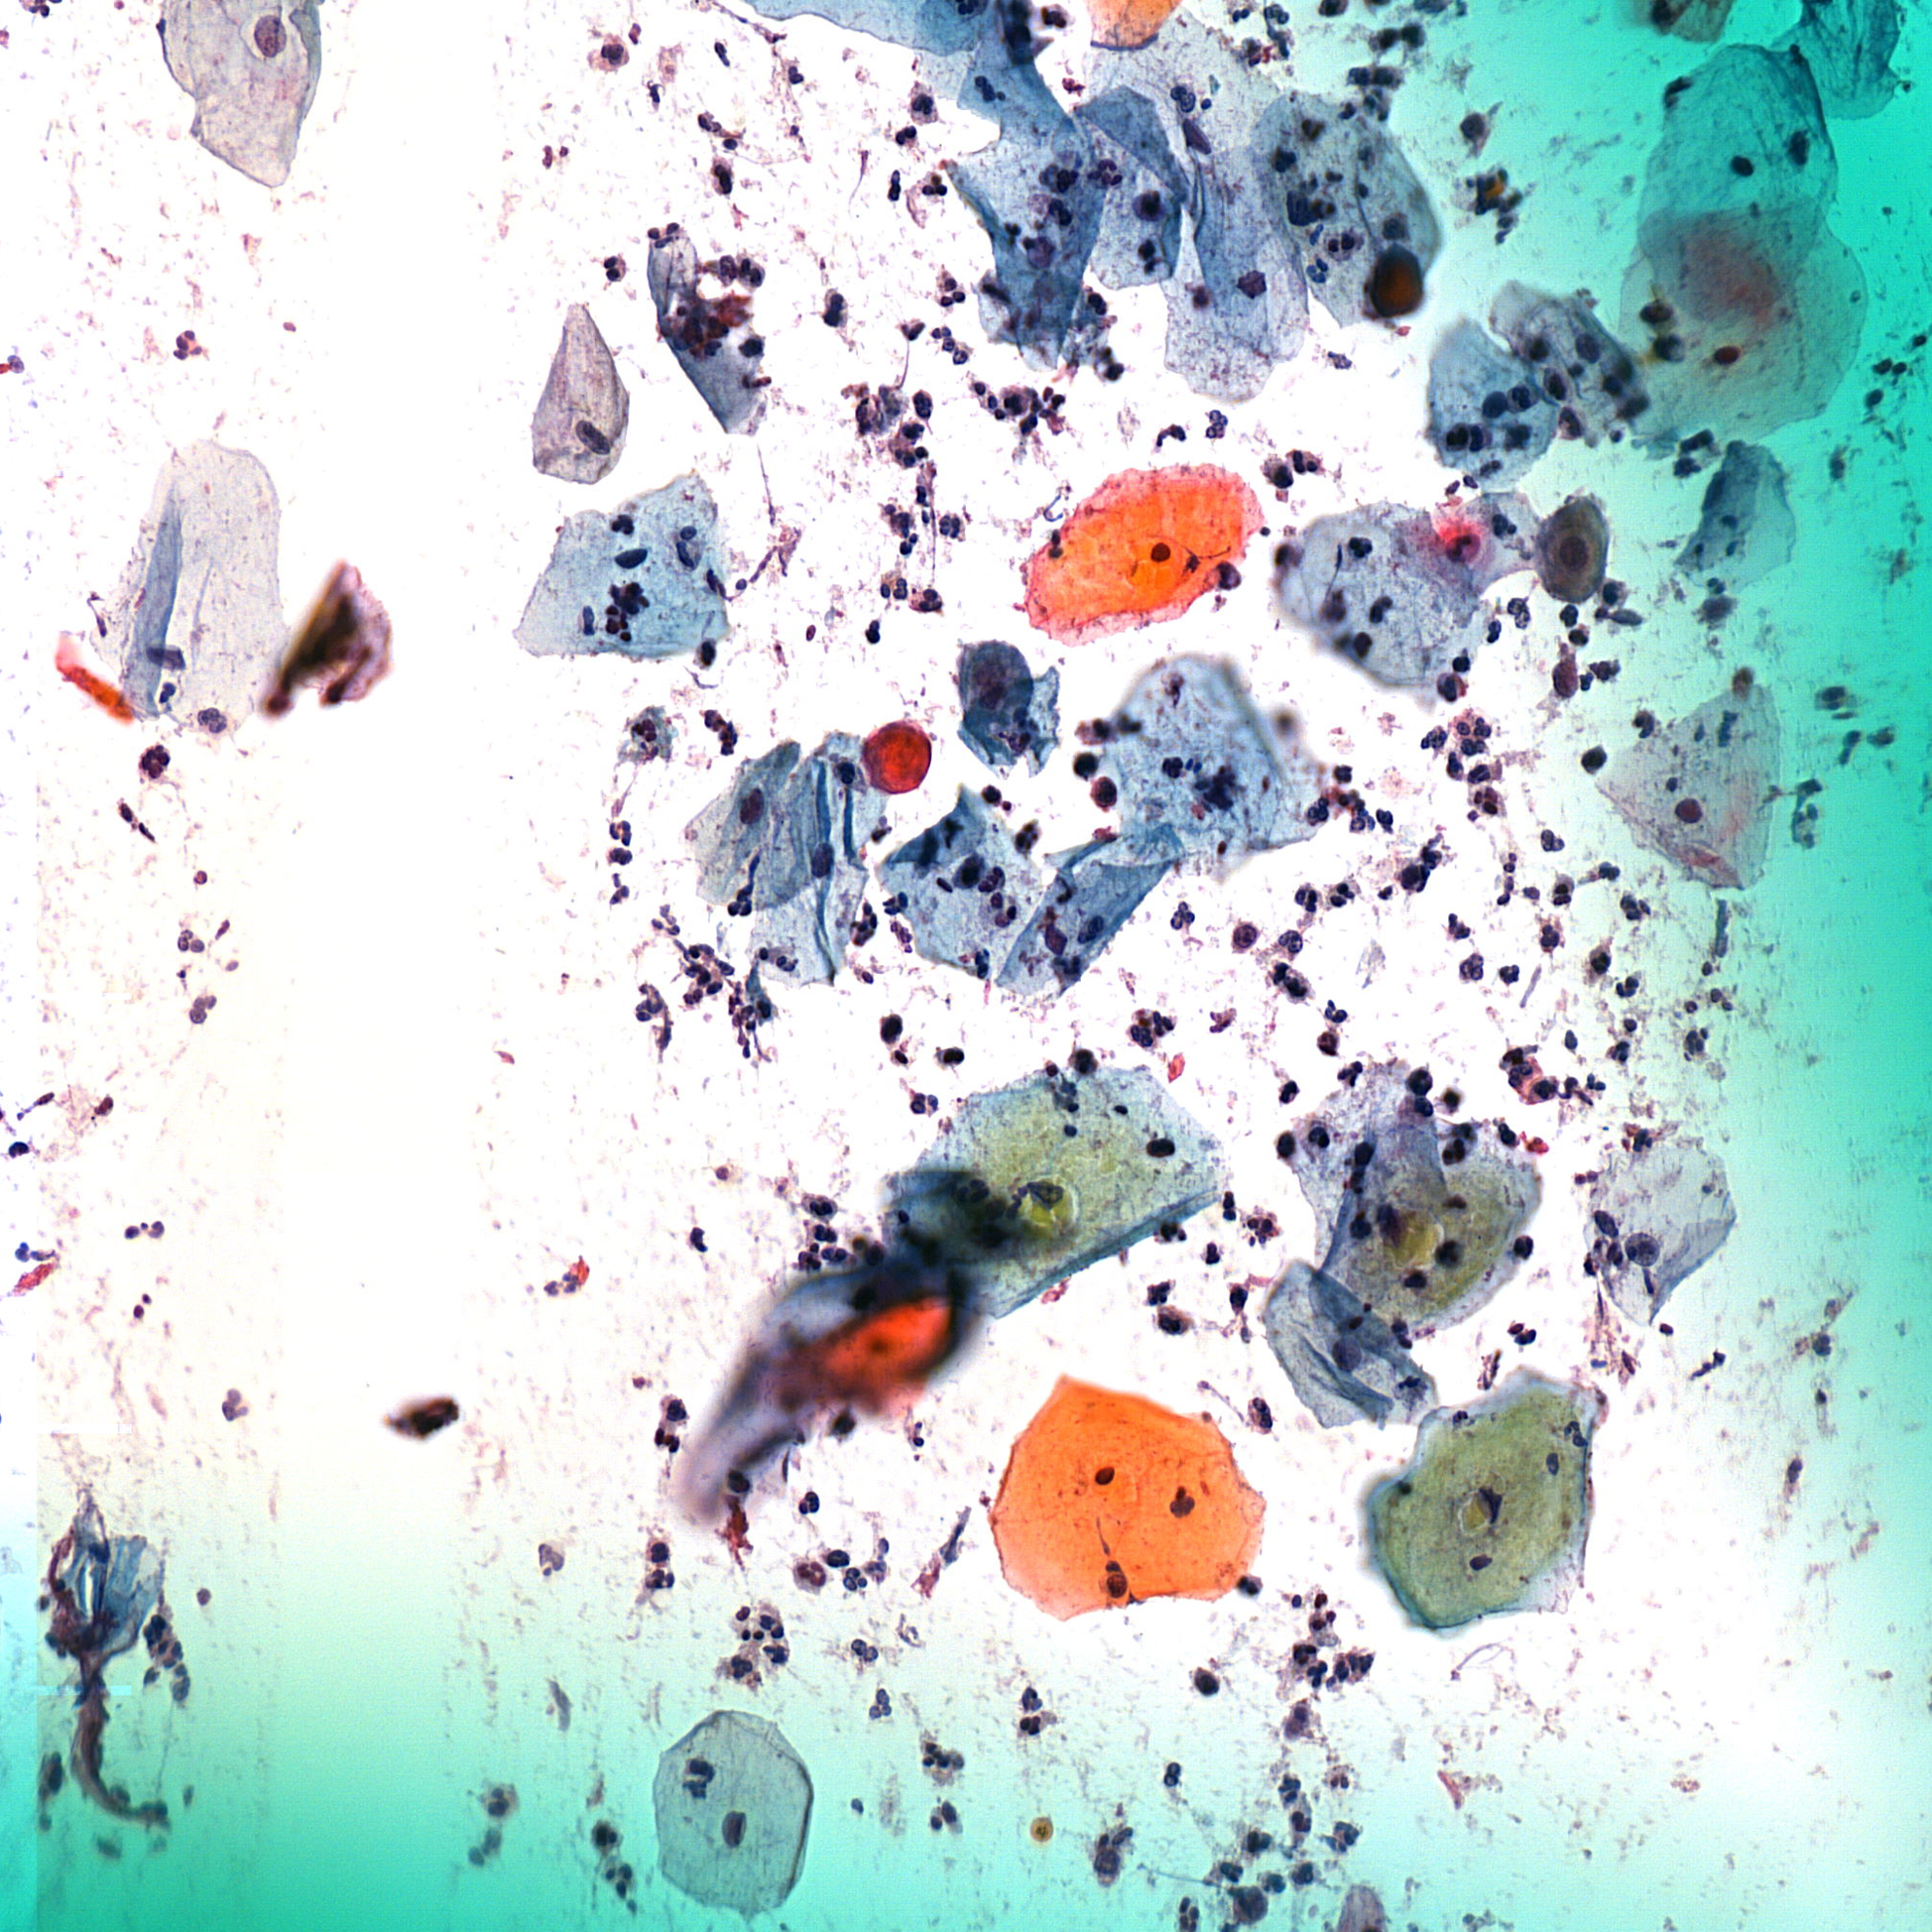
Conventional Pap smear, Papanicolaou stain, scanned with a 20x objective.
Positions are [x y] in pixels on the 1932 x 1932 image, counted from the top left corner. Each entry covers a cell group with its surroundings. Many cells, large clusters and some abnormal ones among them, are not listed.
1. Normal, NILM: [238 108]
2. Normal, NILM: [1138 556]
3. Normal, NILM: [640 582]
4. Normal, NILM: [1381 607]
5. Normal, NILM: [1128 1505]